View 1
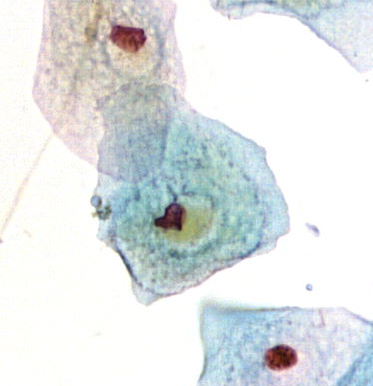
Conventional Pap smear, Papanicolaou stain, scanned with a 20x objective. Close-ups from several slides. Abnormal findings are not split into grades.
No epithelial abnormality (NILM).
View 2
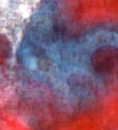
Not suitable for evaluation.
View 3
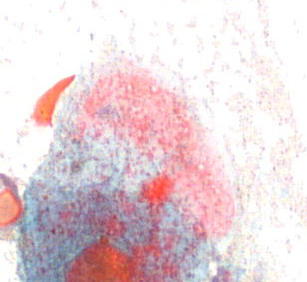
Not suitable for evaluation.
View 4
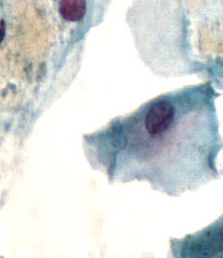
Classified as no epithelial abnormality (NILM).
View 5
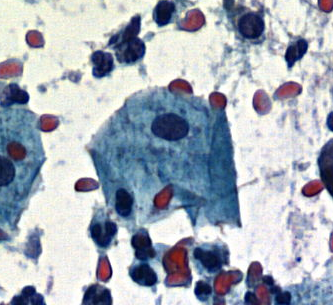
No epithelial abnormality (NILM).